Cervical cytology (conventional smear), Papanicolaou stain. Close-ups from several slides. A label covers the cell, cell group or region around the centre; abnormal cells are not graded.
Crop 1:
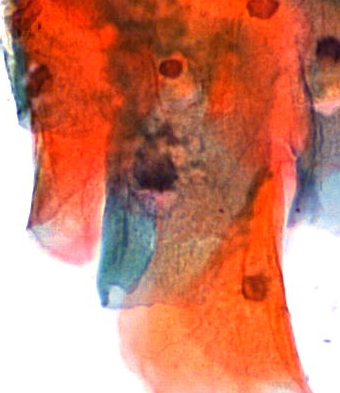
Screening result: not interpretable
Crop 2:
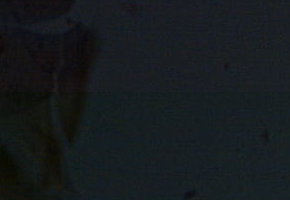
Screening result: not interpretable
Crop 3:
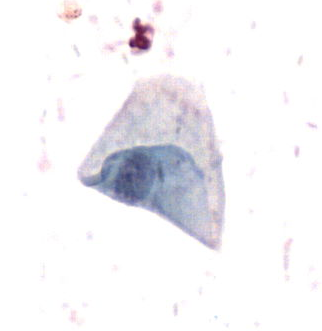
Screening result: normal cells (NILM)
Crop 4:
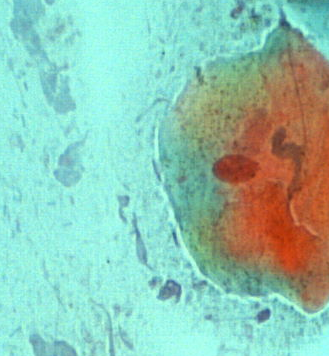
Screening result: normal cells (NILM)
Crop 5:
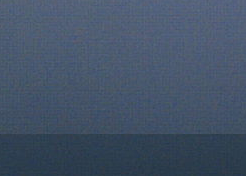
Screening result: not interpretable